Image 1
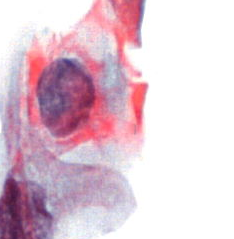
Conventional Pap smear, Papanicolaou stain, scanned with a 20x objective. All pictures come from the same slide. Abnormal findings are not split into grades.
Interpretation: abnormal epithelial cells.
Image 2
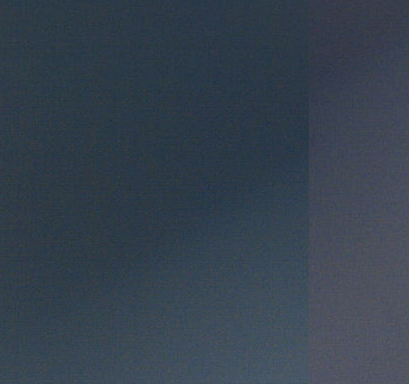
Classified as not interpretable.
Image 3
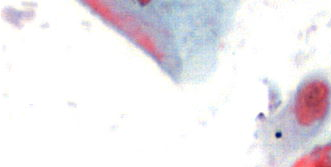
Interpretation: not interpretable.
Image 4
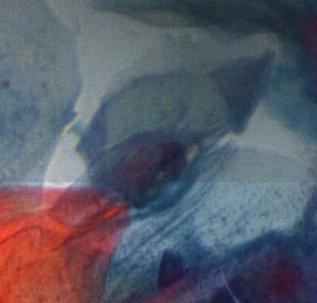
Seen here: not interpretable.
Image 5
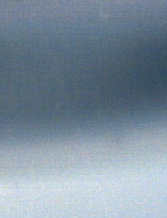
Classified as not interpretable.
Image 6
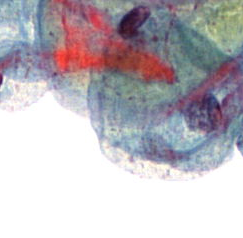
Classified as not interpretable.
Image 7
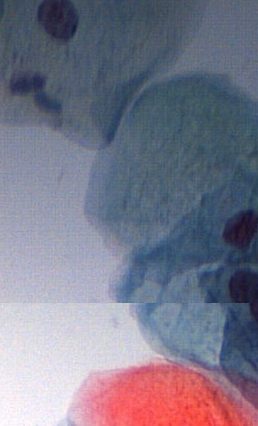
Read as not interpretable.
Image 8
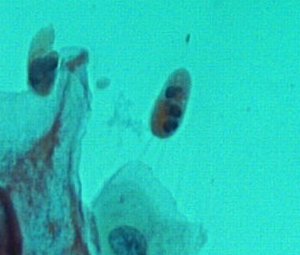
Classified as not interpretable.